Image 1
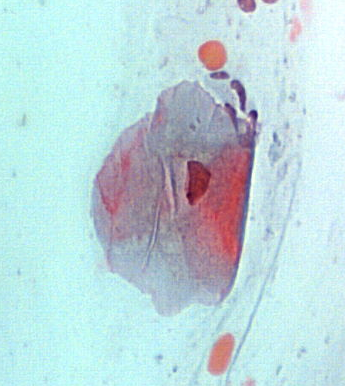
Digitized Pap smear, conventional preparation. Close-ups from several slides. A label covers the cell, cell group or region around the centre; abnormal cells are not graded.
Interpretation: negative for intraepithelial lesion or malignancy (NILM).
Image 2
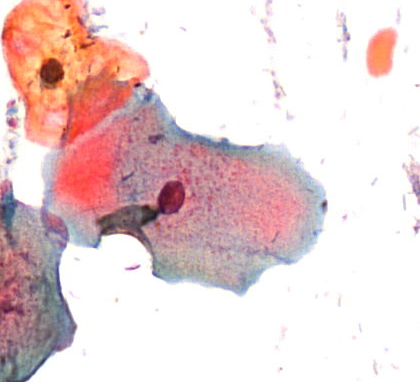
Negative for intraepithelial lesion or malignancy (NILM).
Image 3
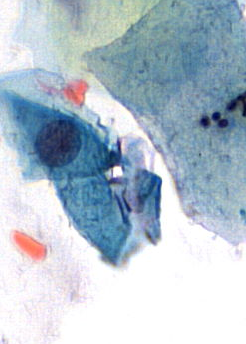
Seen here: epithelial cell abnormality.
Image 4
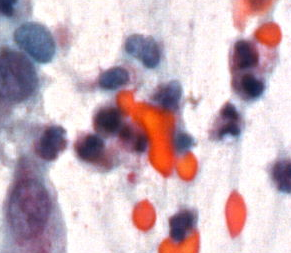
Seen here: epithelial cell abnormality.
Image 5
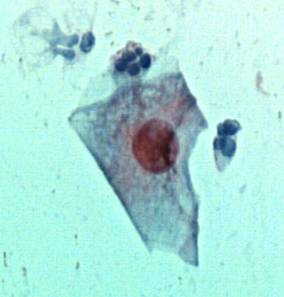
Interpretation: negative for intraepithelial lesion or malignancy (NILM).